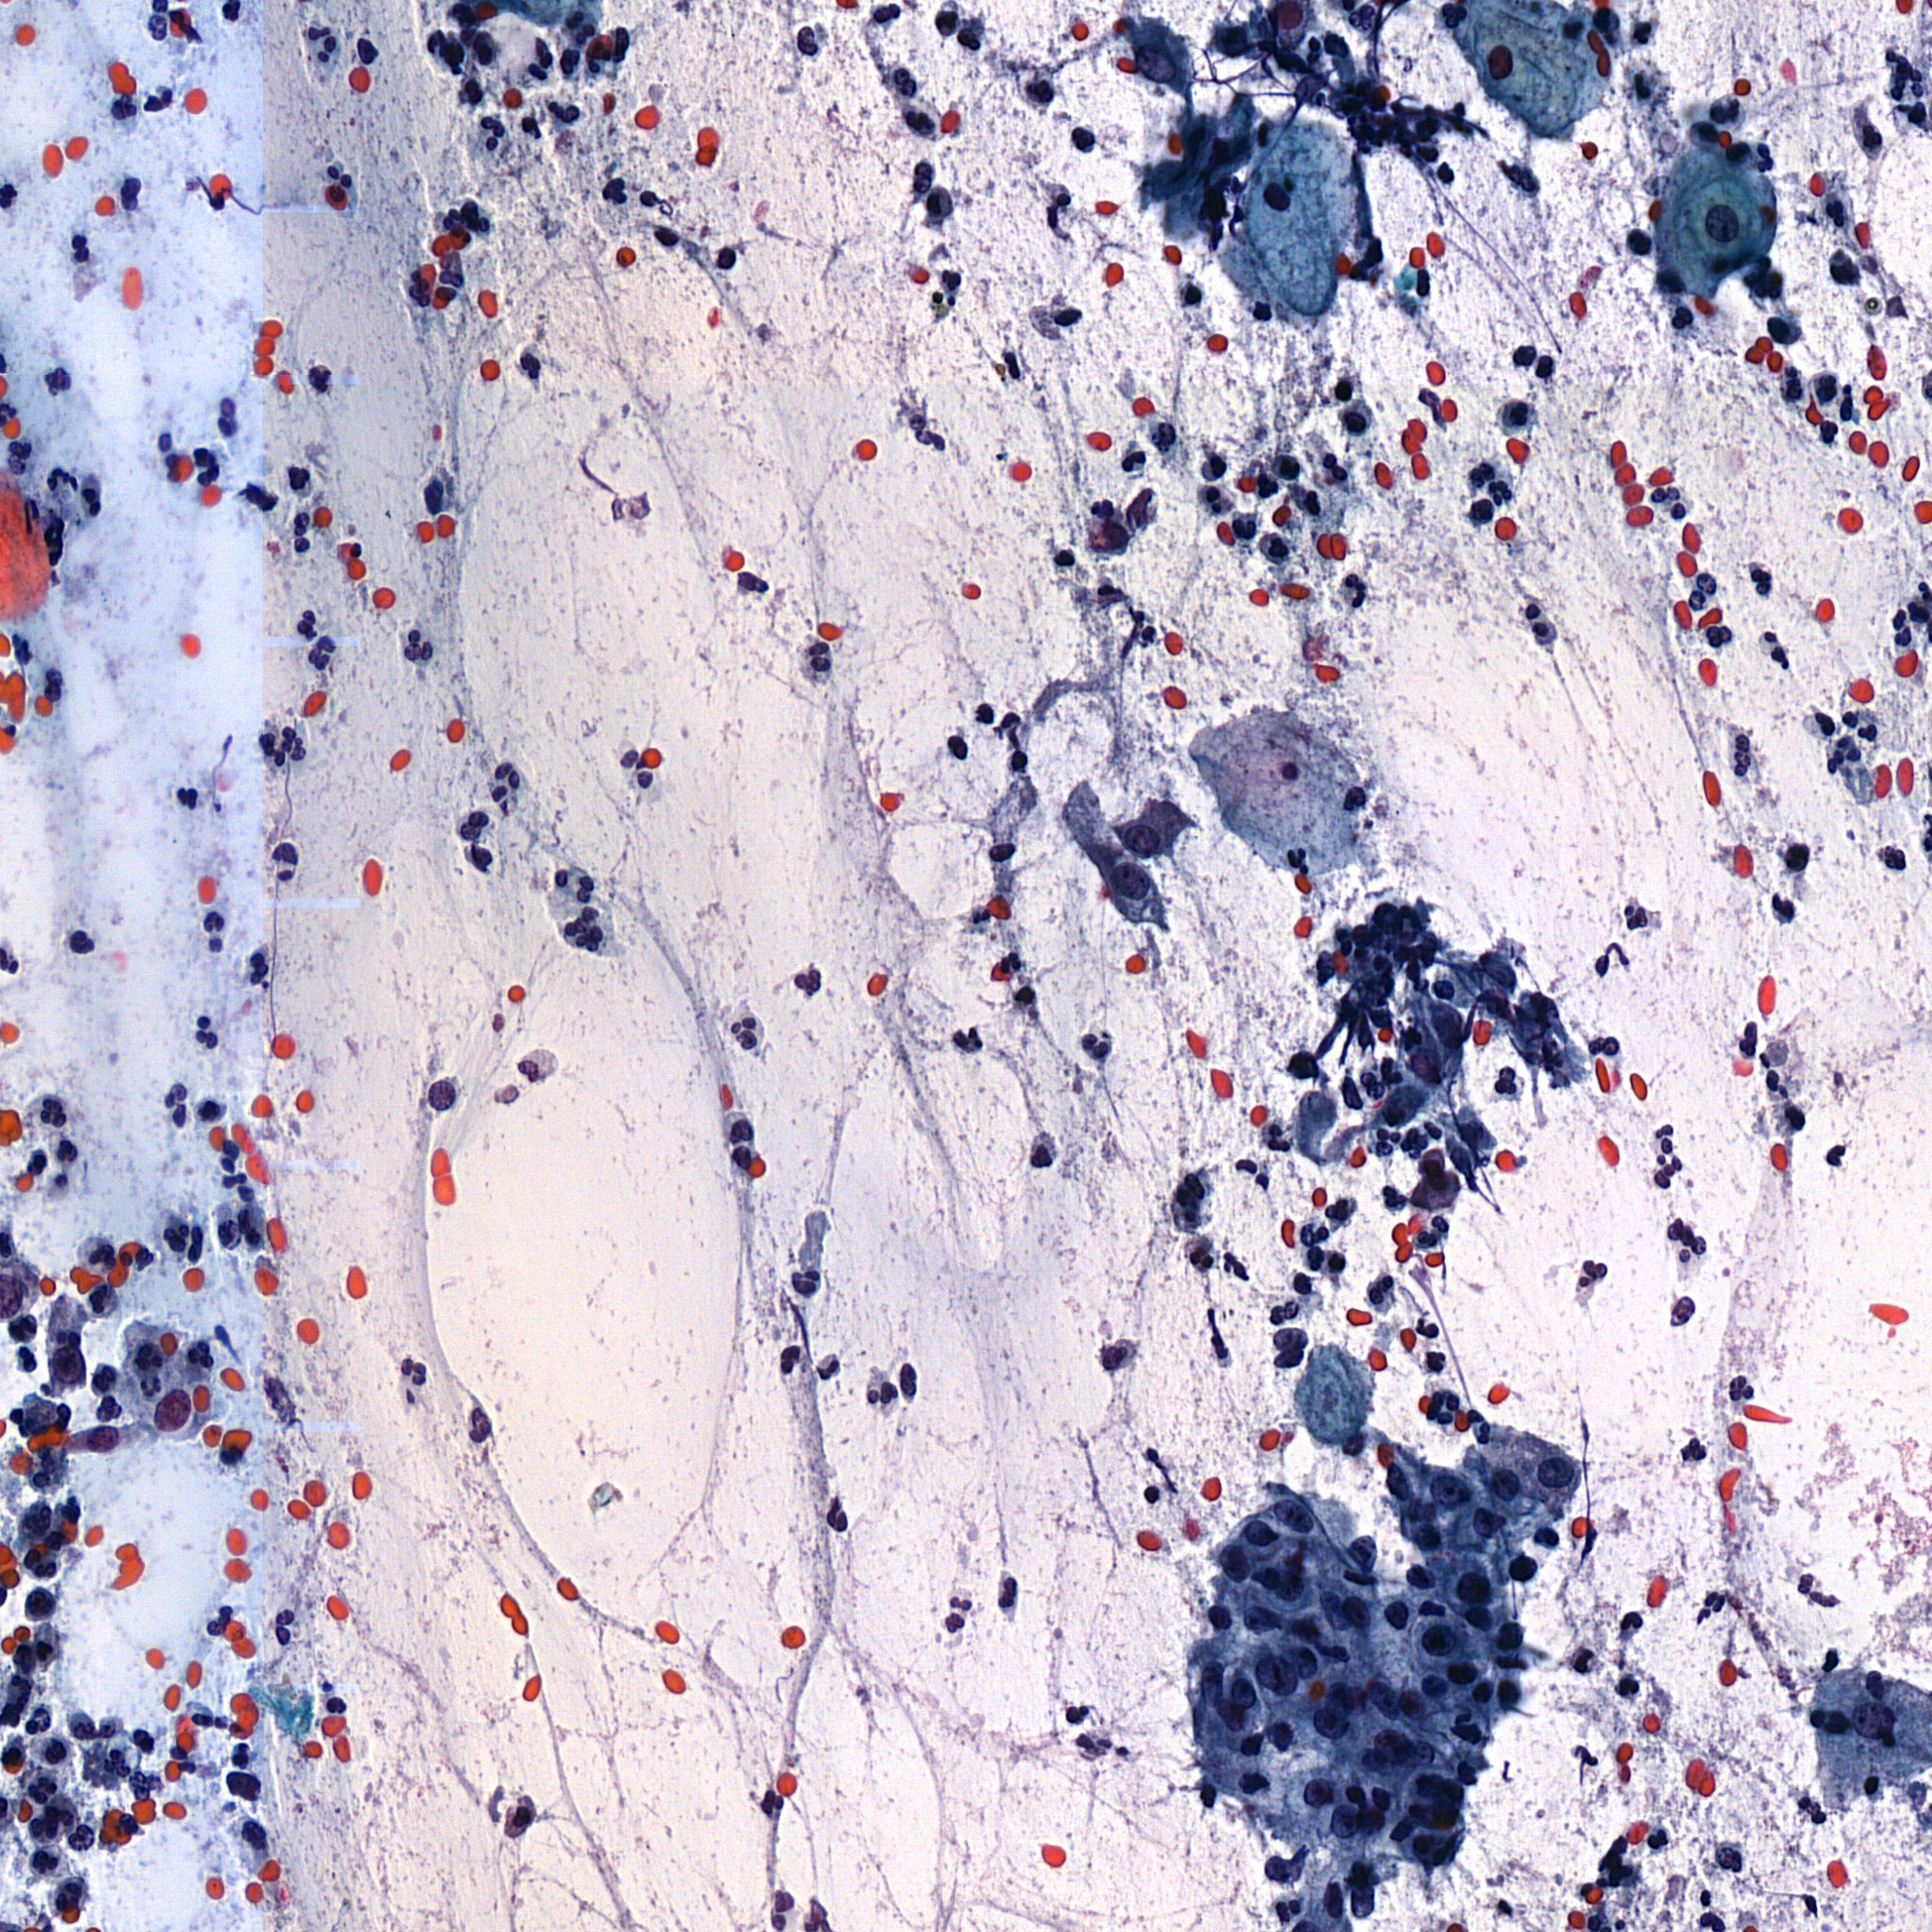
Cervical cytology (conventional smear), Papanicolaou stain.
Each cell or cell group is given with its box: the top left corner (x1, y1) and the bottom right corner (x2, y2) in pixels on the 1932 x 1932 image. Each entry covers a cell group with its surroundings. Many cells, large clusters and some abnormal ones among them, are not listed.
Negative for intraepithelial lesion or malignancy (NILM): x1=1702, y1=1573, x2=1932, y2=1885
Not suitable for evaluation: x1=0, y1=1072, x2=188, y2=1280; x1=0, y1=1124, x2=125, y2=1408; x1=268, y1=1238, x2=521, y2=1477; x1=1202, y1=1256, x2=1468, y2=1543